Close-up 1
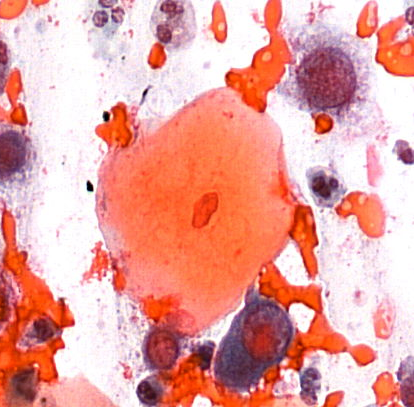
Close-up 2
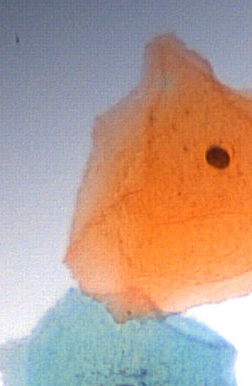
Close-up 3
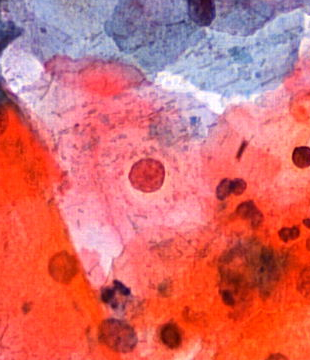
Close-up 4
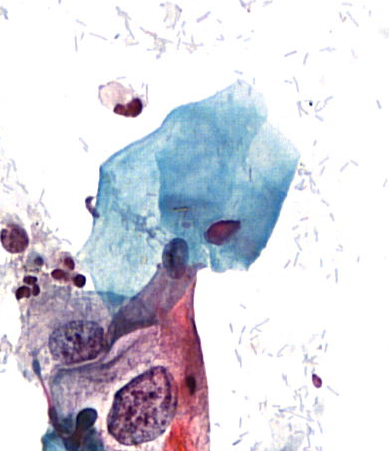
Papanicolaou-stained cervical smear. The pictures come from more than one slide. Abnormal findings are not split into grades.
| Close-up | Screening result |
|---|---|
| 1 | abnormal cells (epithelial cell abnormality) |
| 2 | negative for intraepithelial lesion or malignancy (NILM) |
| 3 | negative for intraepithelial lesion or malignancy (NILM) |
| 4 | abnormal cells (epithelial cell abnormality) |